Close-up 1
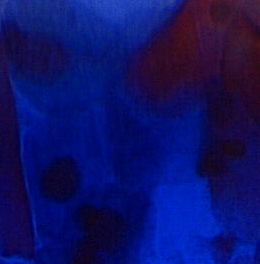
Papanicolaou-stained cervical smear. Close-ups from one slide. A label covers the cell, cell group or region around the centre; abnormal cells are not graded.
Screening result: not suitable for evaluation
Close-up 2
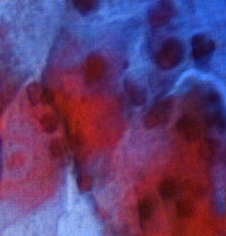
Screening result: no epithelial abnormality (NILM)
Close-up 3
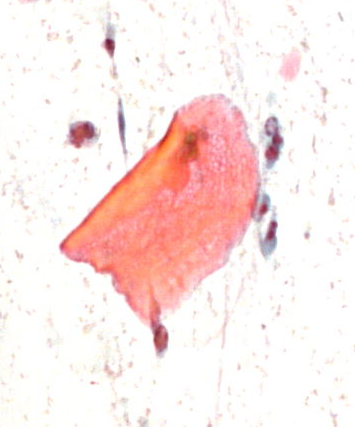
Screening result: no epithelial abnormality (NILM)